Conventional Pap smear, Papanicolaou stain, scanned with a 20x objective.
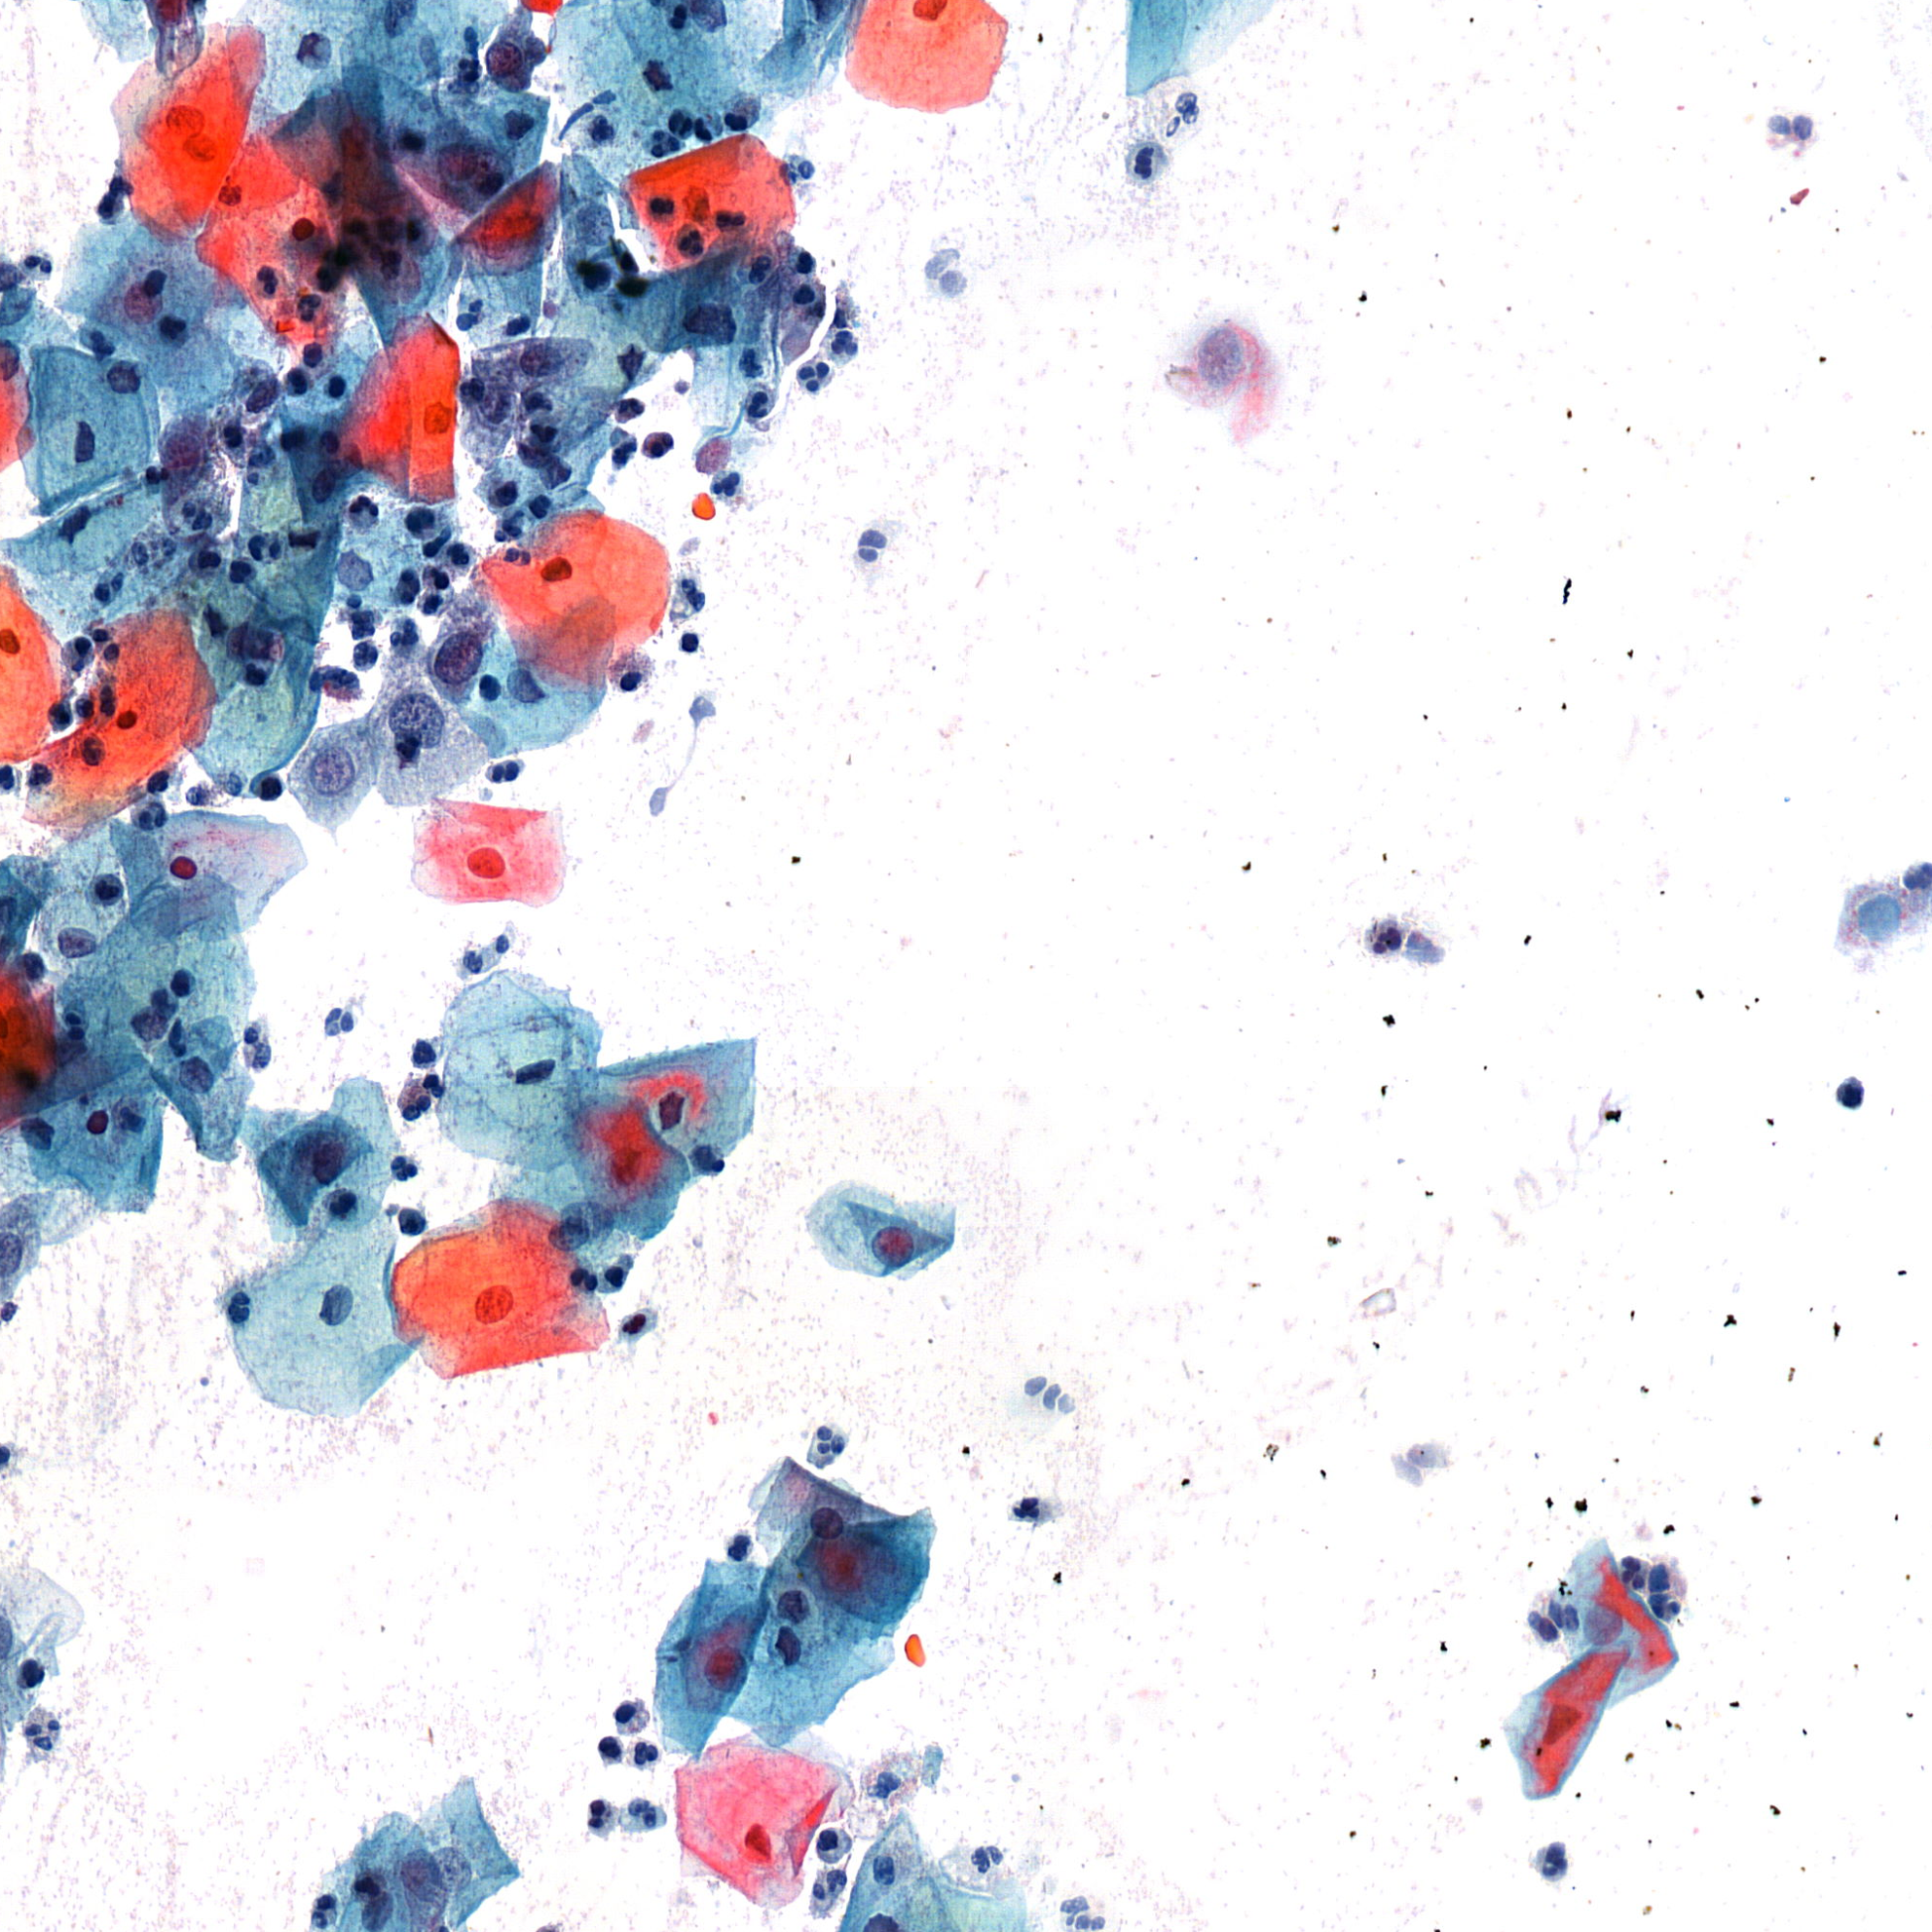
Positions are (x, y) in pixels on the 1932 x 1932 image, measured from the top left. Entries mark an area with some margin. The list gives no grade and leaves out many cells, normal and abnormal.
Normal, NILM: (210, 133); (527, 1079); (881, 1232); (796, 1602); (754, 1828); (404, 1876)